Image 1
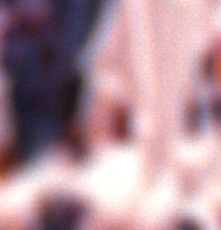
Conventional Pap smear, Papanicolaou stain, scanned with a 20x objective.
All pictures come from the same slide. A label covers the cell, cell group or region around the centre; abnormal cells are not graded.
Read as unsuitable for assessment.
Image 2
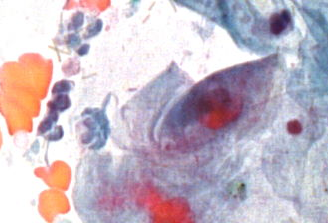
Interpretation: unsuitable for assessment.
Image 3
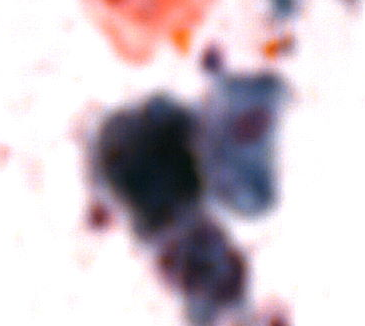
Interpretation: unsuitable for assessment.
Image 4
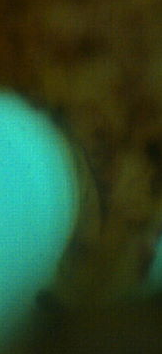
Read as unsuitable for assessment.
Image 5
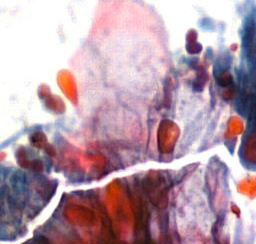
Read as unsuitable for assessment.
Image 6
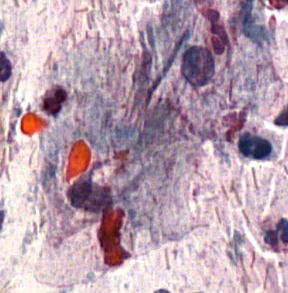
Abnormal cells (epithelial cell abnormality).
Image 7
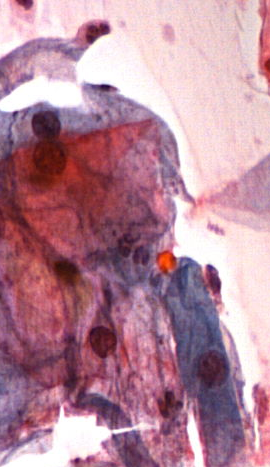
Seen here: unsuitable for assessment.
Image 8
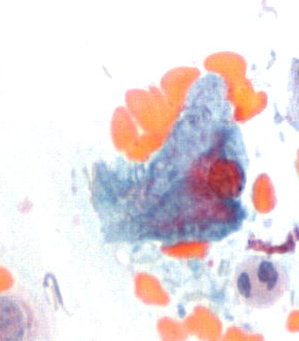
Classified as unsuitable for assessment.